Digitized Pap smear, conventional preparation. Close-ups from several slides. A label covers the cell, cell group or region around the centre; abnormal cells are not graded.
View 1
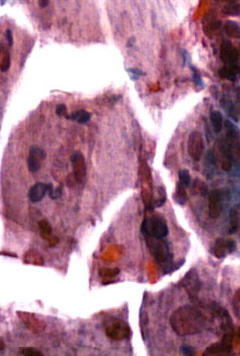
{"screening_result": "not interpretable"}
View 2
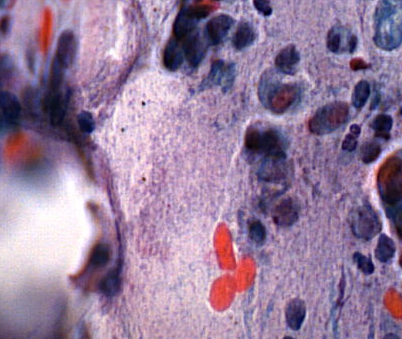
{"screening_result": "not interpretable"}
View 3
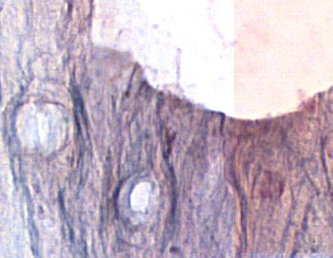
{"screening_result": "not interpretable"}
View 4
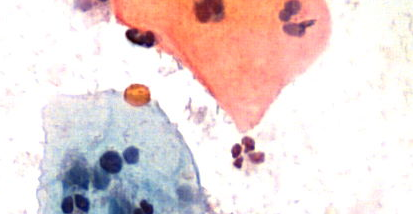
{"screening_result": "normal cells (NILM)"}
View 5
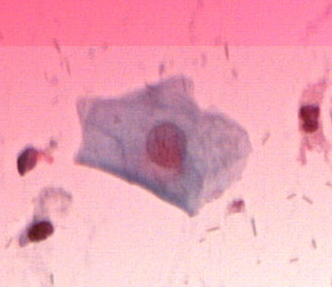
{"screening_result": "normal cells (NILM)"}
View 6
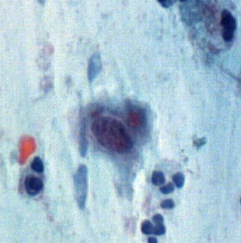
{"screening_result": "normal cells (NILM)"}